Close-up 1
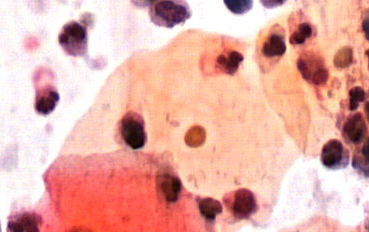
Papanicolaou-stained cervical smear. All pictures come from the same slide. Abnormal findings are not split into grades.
No epithelial abnormality (NILM).
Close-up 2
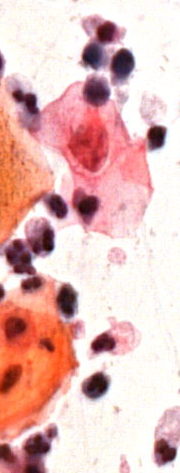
Seen here: abnormal cells (epithelial cell abnormality).
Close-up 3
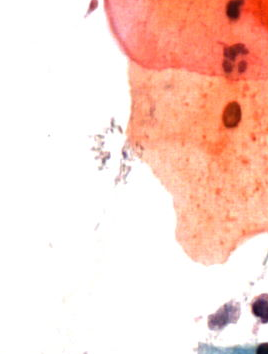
Read as no epithelial abnormality (NILM).